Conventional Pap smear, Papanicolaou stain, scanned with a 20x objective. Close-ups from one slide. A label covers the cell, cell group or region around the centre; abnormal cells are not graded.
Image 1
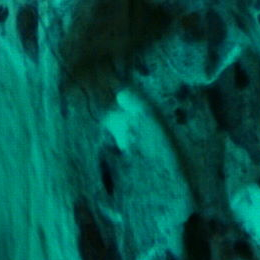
Screening result: unsuitable for assessment
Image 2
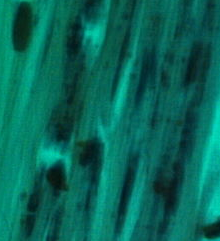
Screening result: unsuitable for assessment